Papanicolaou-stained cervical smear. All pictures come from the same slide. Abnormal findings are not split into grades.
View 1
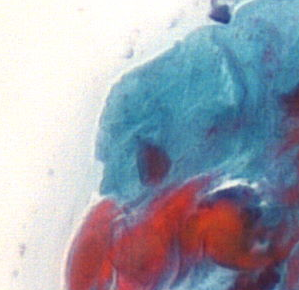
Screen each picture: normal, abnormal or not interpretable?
Read as negative for intraepithelial lesion or malignancy (NILM).
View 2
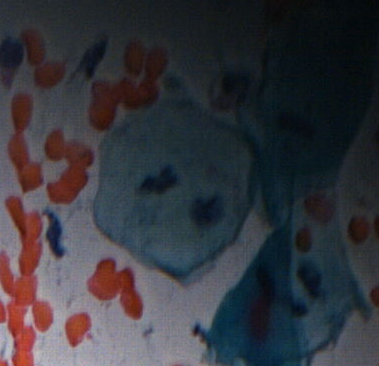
Classified as negative for intraepithelial lesion or malignancy (NILM).